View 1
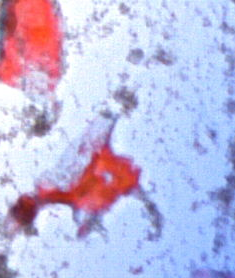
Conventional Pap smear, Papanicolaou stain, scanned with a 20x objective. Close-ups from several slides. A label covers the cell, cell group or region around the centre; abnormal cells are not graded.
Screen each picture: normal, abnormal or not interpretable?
Interpretation: unsuitable for assessment.
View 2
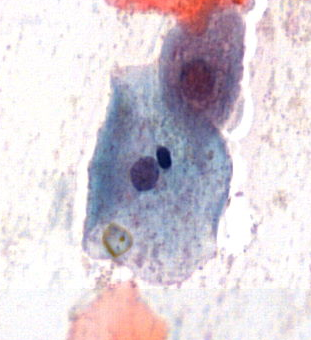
Read as abnormal cells (epithelial cell abnormality).